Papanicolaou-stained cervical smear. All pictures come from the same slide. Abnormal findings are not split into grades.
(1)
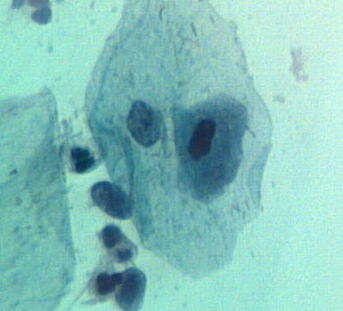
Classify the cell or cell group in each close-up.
Negative for intraepithelial lesion or malignancy (NILM).
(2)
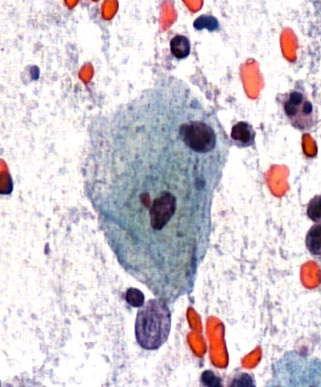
Negative for intraepithelial lesion or malignancy (NILM).
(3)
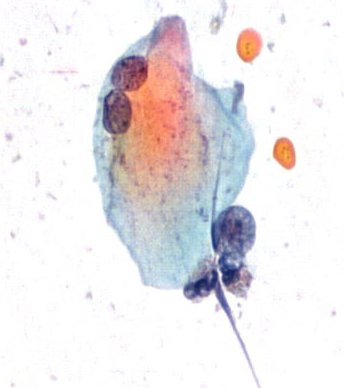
Read as abnormal epithelial cells.
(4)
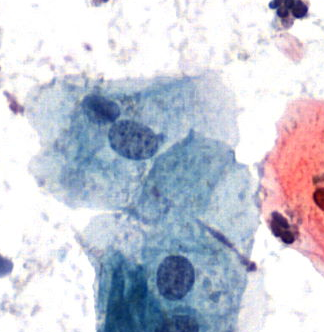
Read as negative for intraepithelial lesion or malignancy (NILM).
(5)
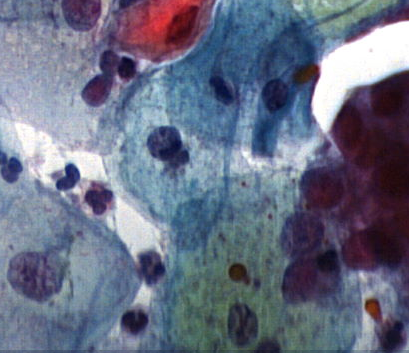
Seen here: abnormal epithelial cells.